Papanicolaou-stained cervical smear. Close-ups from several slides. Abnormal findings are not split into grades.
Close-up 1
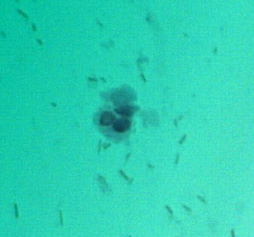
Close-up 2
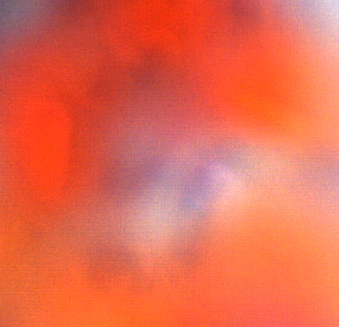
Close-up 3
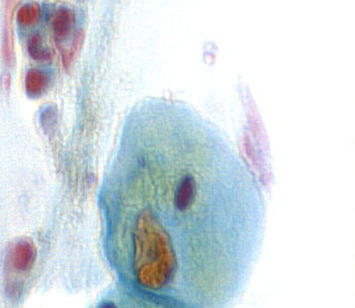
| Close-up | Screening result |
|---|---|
| 1 | unsuitable for assessment |
| 2 | unsuitable for assessment |
| 3 | no epithelial abnormality (NILM) |